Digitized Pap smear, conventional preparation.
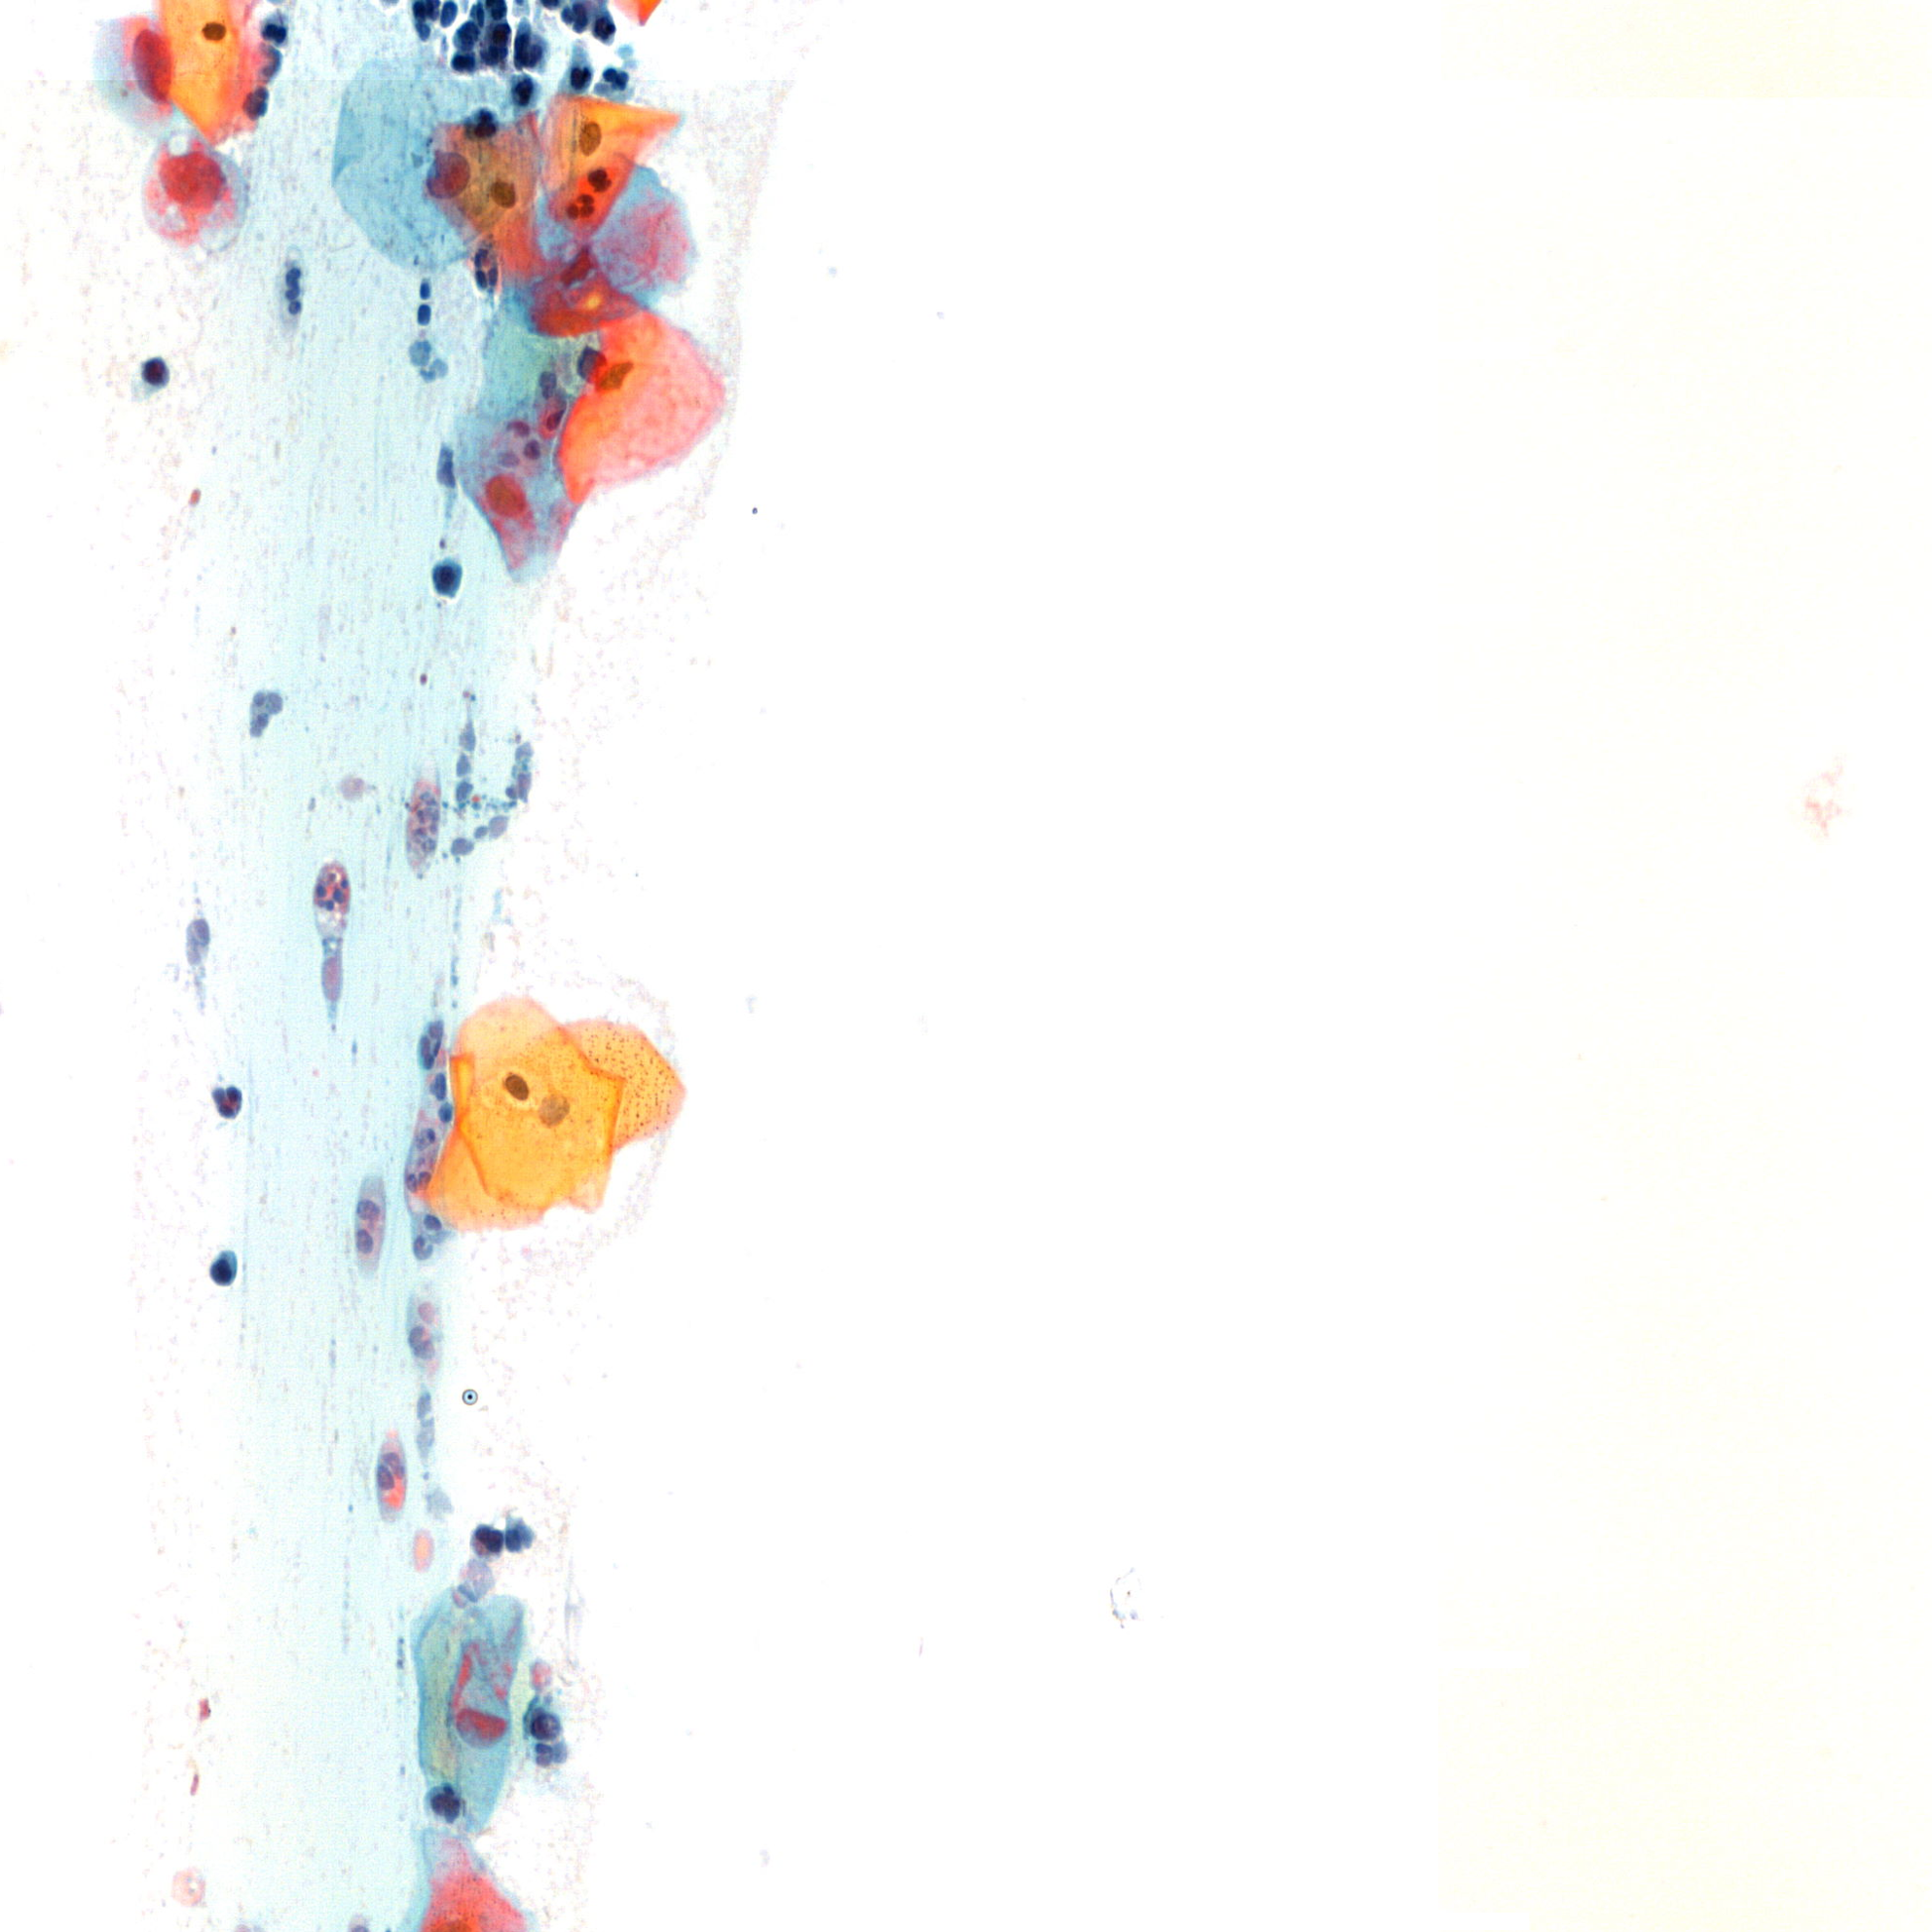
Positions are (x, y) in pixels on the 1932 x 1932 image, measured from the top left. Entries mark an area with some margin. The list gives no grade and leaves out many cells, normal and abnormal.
1. Negative for intraepithelial lesion or malignancy (NILM): (584, 141)
2. Negative for intraepithelial lesion or malignancy (NILM): (389, 174)
3. Negative for intraepithelial lesion or malignancy (NILM): (609, 1096)